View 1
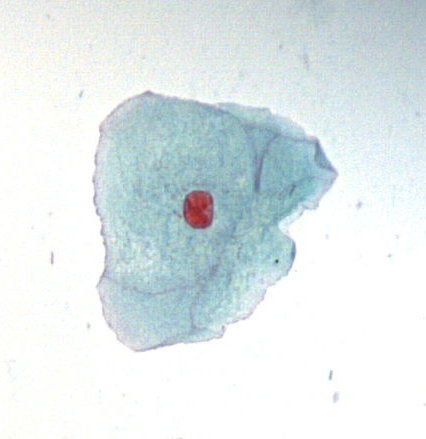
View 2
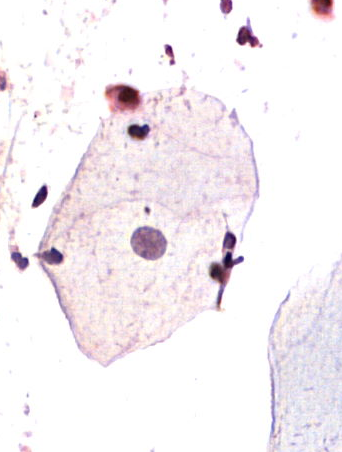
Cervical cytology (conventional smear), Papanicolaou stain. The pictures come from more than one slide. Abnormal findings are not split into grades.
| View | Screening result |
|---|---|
| 1 | negative for intraepithelial lesion or malignancy (NILM) |
| 2 | negative for intraepithelial lesion or malignancy (NILM) |